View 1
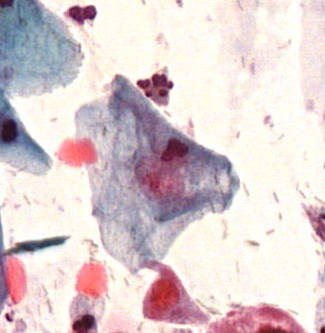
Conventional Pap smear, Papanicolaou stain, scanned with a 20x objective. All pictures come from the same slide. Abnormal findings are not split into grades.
Screening result: abnormal epithelial cells
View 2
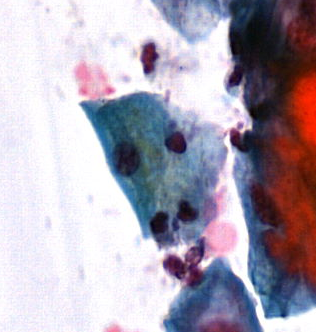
Screening result: normal cells (NILM)
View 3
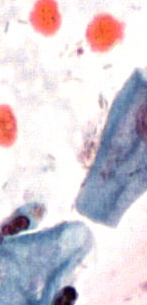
Screening result: unsuitable for assessment